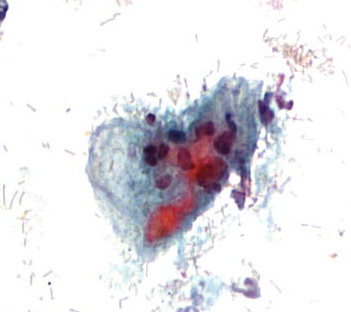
Conventional Pap smear, Papanicolaou stain, scanned with a 20x objective.
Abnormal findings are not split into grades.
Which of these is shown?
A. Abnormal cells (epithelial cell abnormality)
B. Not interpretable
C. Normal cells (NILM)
B. Not interpretable